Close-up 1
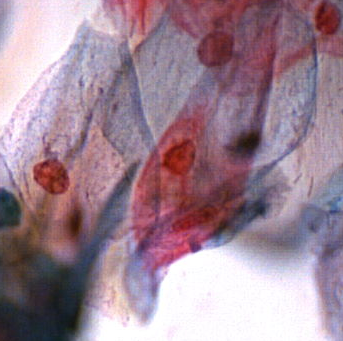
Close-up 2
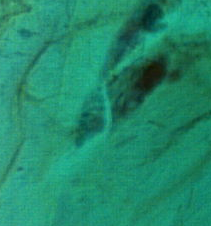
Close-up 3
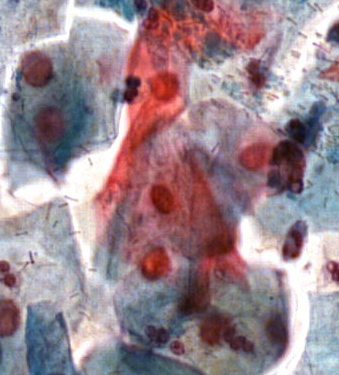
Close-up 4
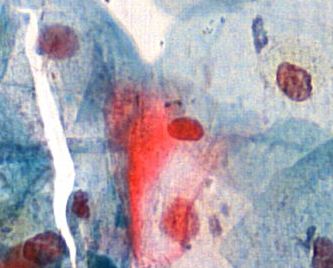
Papanicolaou-stained cervical smear.
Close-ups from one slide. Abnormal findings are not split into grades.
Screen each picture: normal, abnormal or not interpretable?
Close-up 1: normal, NILM
Close-up 2: not suitable for evaluation
Close-up 3: normal, NILM
Close-up 4: normal, NILM